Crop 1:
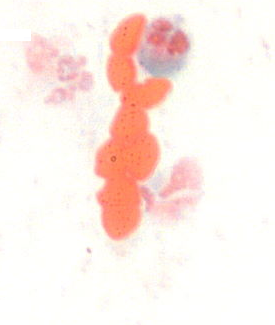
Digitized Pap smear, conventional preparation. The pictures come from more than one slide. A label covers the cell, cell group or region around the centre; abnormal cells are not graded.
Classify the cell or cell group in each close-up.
Classified as unsuitable for assessment.
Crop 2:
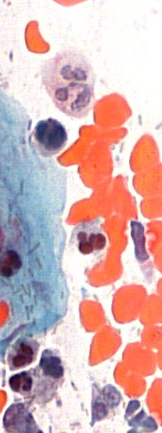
Read as unsuitable for assessment.
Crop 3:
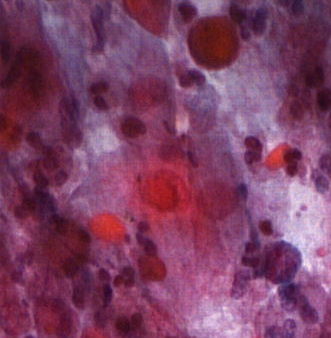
Seen here: unsuitable for assessment.
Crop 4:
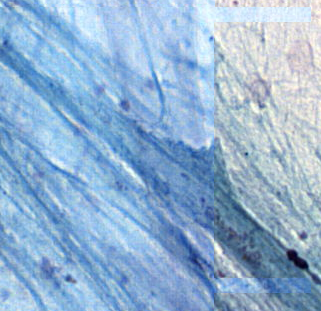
Seen here: unsuitable for assessment.